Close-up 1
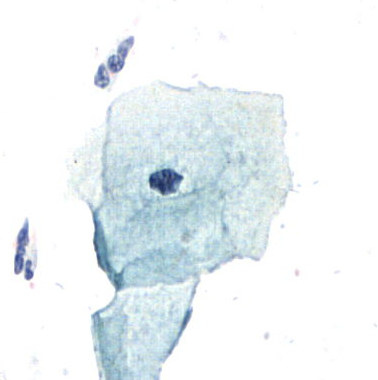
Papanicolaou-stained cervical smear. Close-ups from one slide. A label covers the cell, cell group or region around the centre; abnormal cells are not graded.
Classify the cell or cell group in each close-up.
Interpretation: normal, NILM.
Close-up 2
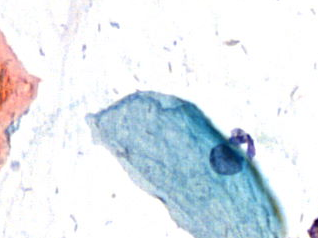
Read as normal, NILM.
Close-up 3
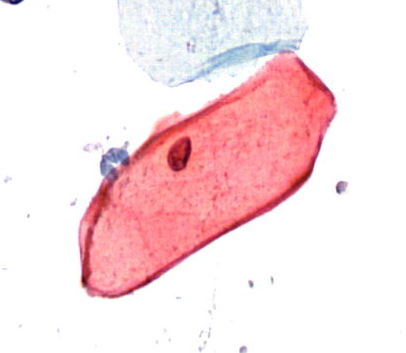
Seen here: normal, NILM.